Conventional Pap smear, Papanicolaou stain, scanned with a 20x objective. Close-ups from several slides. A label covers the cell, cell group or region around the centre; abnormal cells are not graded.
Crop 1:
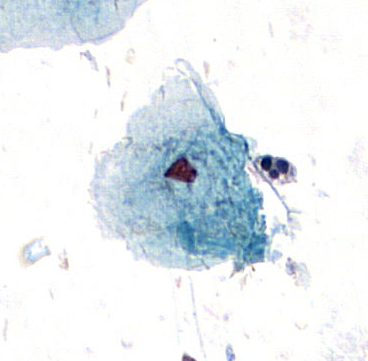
Screening result: normal, NILM
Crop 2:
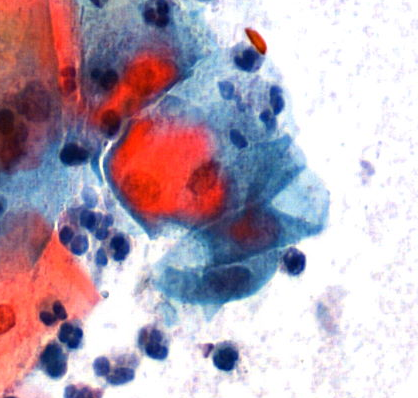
Screening result: normal, NILM
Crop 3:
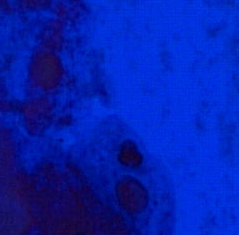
Screening result: not suitable for evaluation
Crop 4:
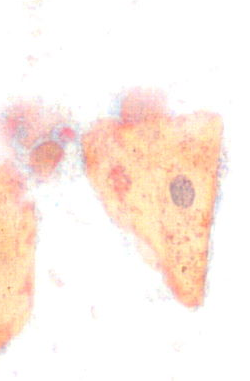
Screening result: not suitable for evaluation
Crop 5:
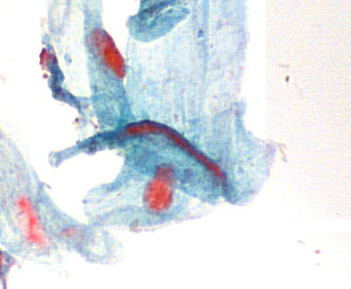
Screening result: normal, NILM
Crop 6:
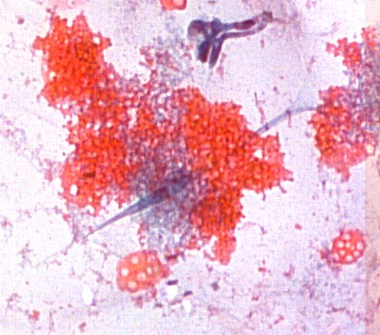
Screening result: not suitable for evaluation
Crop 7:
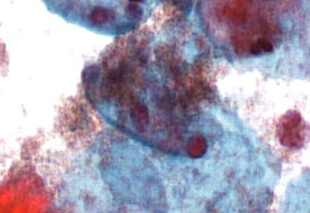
Screening result: normal, NILM
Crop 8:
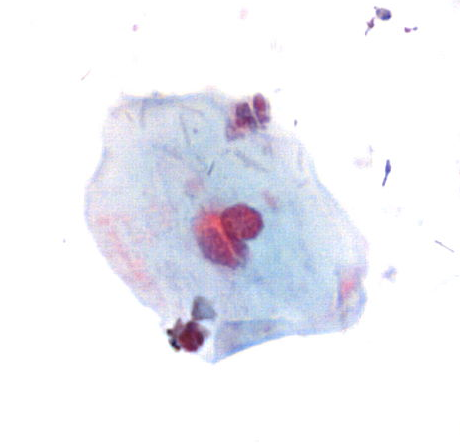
Screening result: normal, NILM